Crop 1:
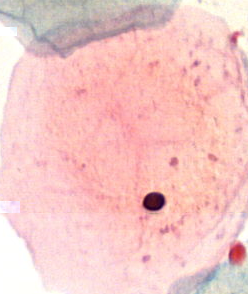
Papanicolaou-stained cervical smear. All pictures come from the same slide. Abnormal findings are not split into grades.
Screening result: no epithelial abnormality (NILM)
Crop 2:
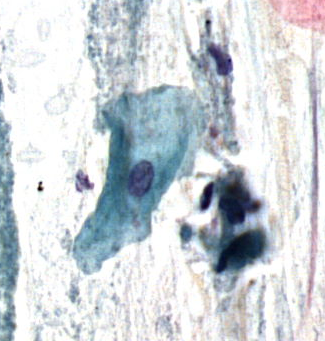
Screening result: no epithelial abnormality (NILM)
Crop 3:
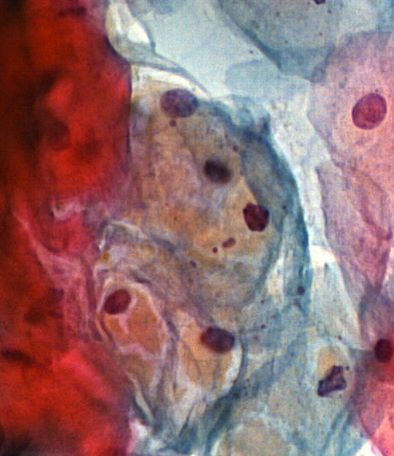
Screening result: no epithelial abnormality (NILM)